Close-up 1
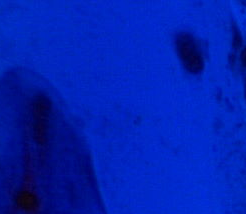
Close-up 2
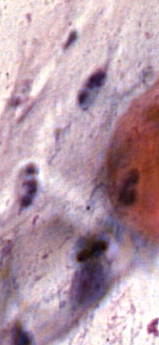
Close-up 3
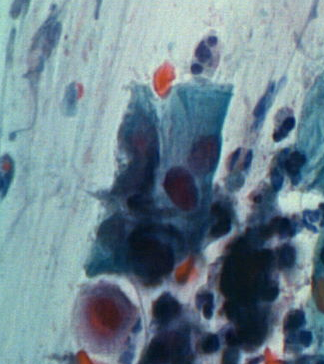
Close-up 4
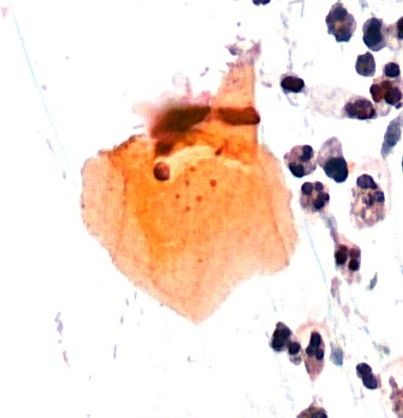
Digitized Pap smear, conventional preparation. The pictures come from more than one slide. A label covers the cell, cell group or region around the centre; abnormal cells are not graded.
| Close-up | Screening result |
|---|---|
| 1 | not interpretable |
| 2 | not interpretable |
| 3 | abnormal epithelial cells |
| 4 | normal cells (NILM) |